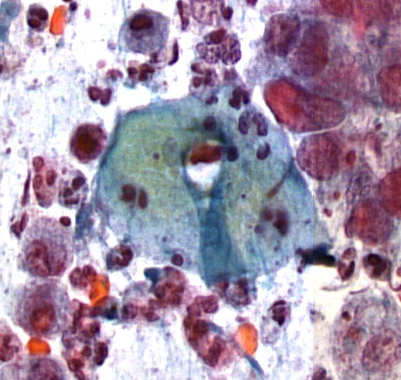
Digitized Pap smear, conventional preparation.
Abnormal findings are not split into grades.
Interpretation: abnormal cells (epithelial cell abnormality).